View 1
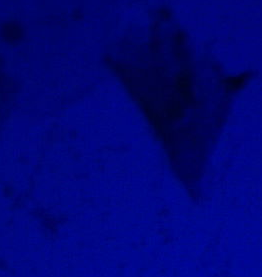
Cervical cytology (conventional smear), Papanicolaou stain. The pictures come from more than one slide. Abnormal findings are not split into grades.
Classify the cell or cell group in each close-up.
Classified as not interpretable.
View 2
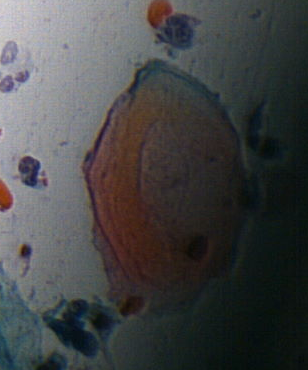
Seen here: not interpretable.
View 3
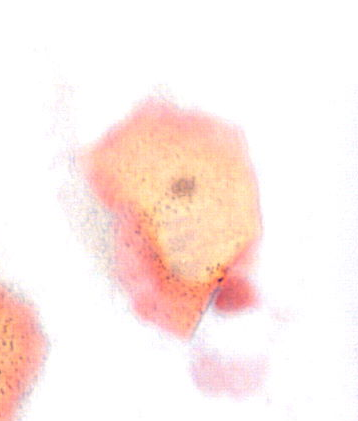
Interpretation: not interpretable.
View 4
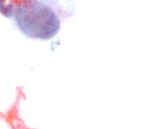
Seen here: not interpretable.